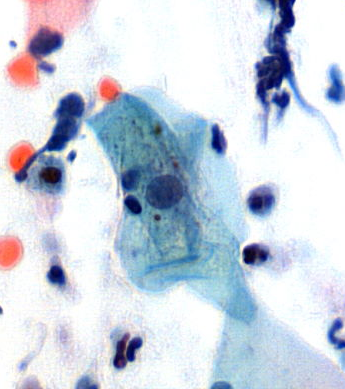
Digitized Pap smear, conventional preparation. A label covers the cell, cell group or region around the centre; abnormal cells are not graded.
Seen here: normal, NILM.